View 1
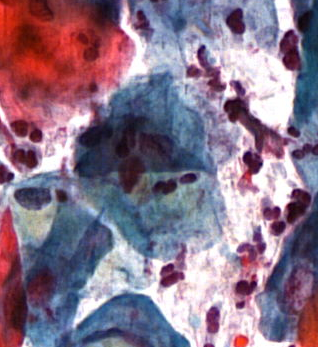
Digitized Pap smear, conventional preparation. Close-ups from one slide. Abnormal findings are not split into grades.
Classified as negative for intraepithelial lesion or malignancy (NILM).
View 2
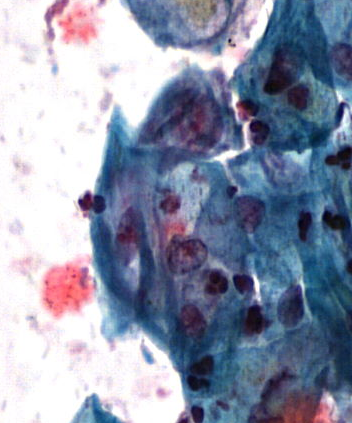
Abnormal epithelial cells.
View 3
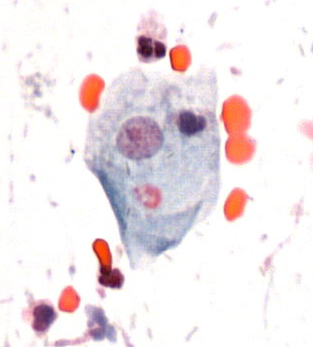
Read as abnormal epithelial cells.
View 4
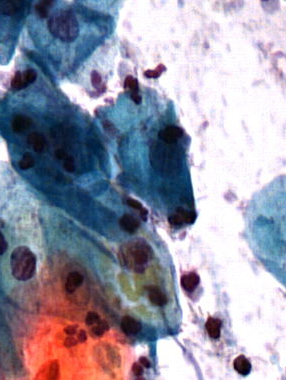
Read as negative for intraepithelial lesion or malignancy (NILM).